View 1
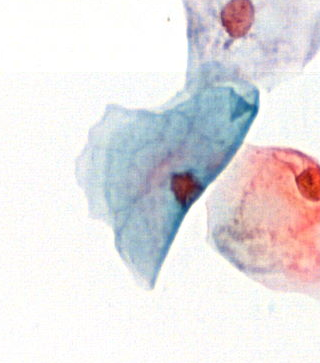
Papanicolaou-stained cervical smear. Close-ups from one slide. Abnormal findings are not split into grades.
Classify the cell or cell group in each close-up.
Classified as negative for intraepithelial lesion or malignancy (NILM).
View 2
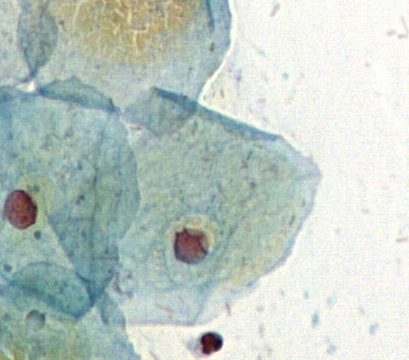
Classified as negative for intraepithelial lesion or malignancy (NILM).
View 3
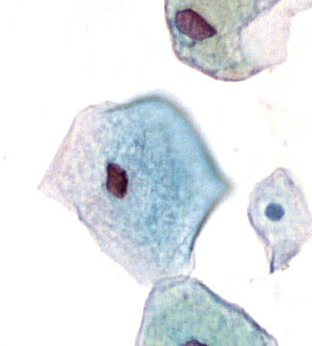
Negative for intraepithelial lesion or malignancy (NILM).
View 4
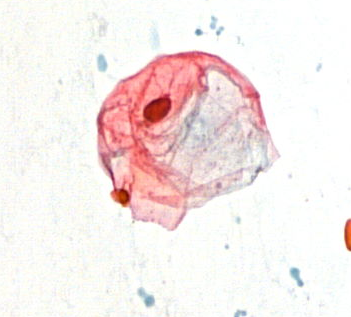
Interpretation: negative for intraepithelial lesion or malignancy (NILM).
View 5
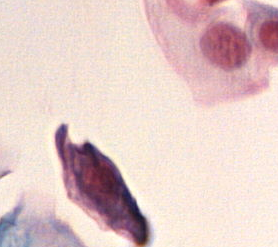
Seen here: not suitable for evaluation.